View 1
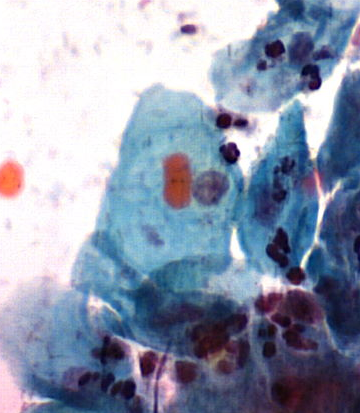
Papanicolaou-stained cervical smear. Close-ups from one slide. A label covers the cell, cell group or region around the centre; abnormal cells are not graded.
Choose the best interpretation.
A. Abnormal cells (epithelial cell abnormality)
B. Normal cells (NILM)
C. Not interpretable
B. Normal cells (NILM)
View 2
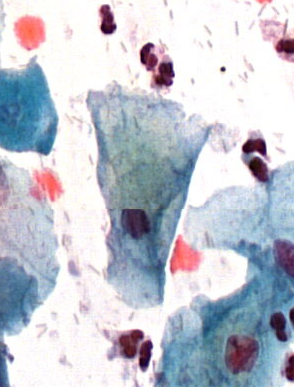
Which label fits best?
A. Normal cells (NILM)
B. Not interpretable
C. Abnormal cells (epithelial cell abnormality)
A. Normal cells (NILM)